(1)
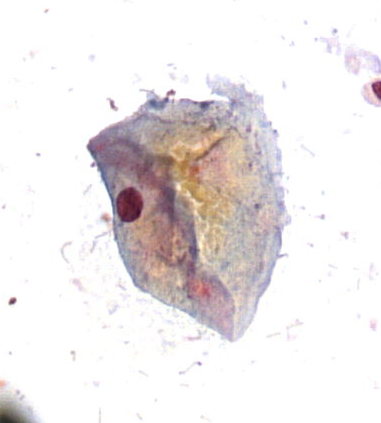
Cervical cytology (conventional smear), Papanicolaou stain.
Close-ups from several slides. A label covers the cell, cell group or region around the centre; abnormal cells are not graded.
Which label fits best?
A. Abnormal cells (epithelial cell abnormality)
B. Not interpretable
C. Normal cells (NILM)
C. Normal cells (NILM)
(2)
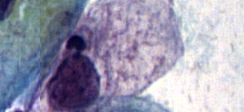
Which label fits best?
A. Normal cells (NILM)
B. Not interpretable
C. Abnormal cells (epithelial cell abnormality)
C. Abnormal cells (epithelial cell abnormality)